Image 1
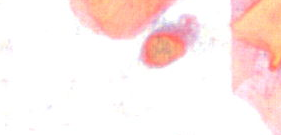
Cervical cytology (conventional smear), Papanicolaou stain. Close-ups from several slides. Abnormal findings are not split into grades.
Interpretation: unsuitable for assessment.
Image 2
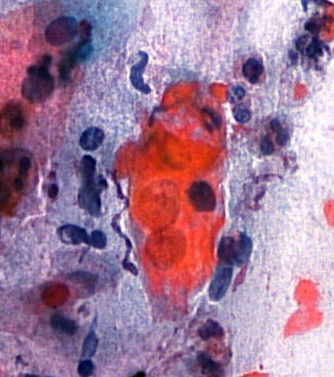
Abnormal epithelial cells.
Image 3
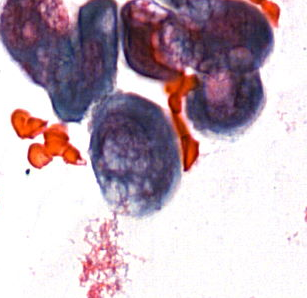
Abnormal epithelial cells.
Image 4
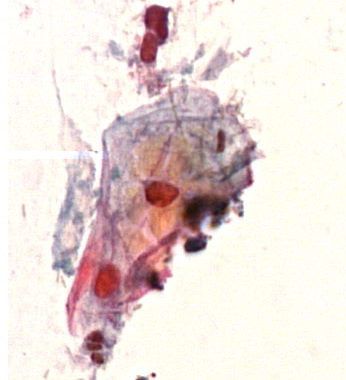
Interpretation: normal cells (NILM).
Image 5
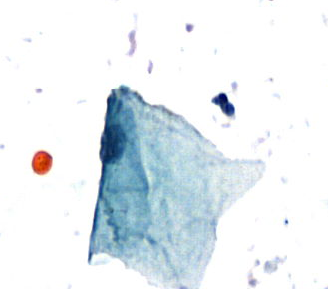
Seen here: normal cells (NILM).